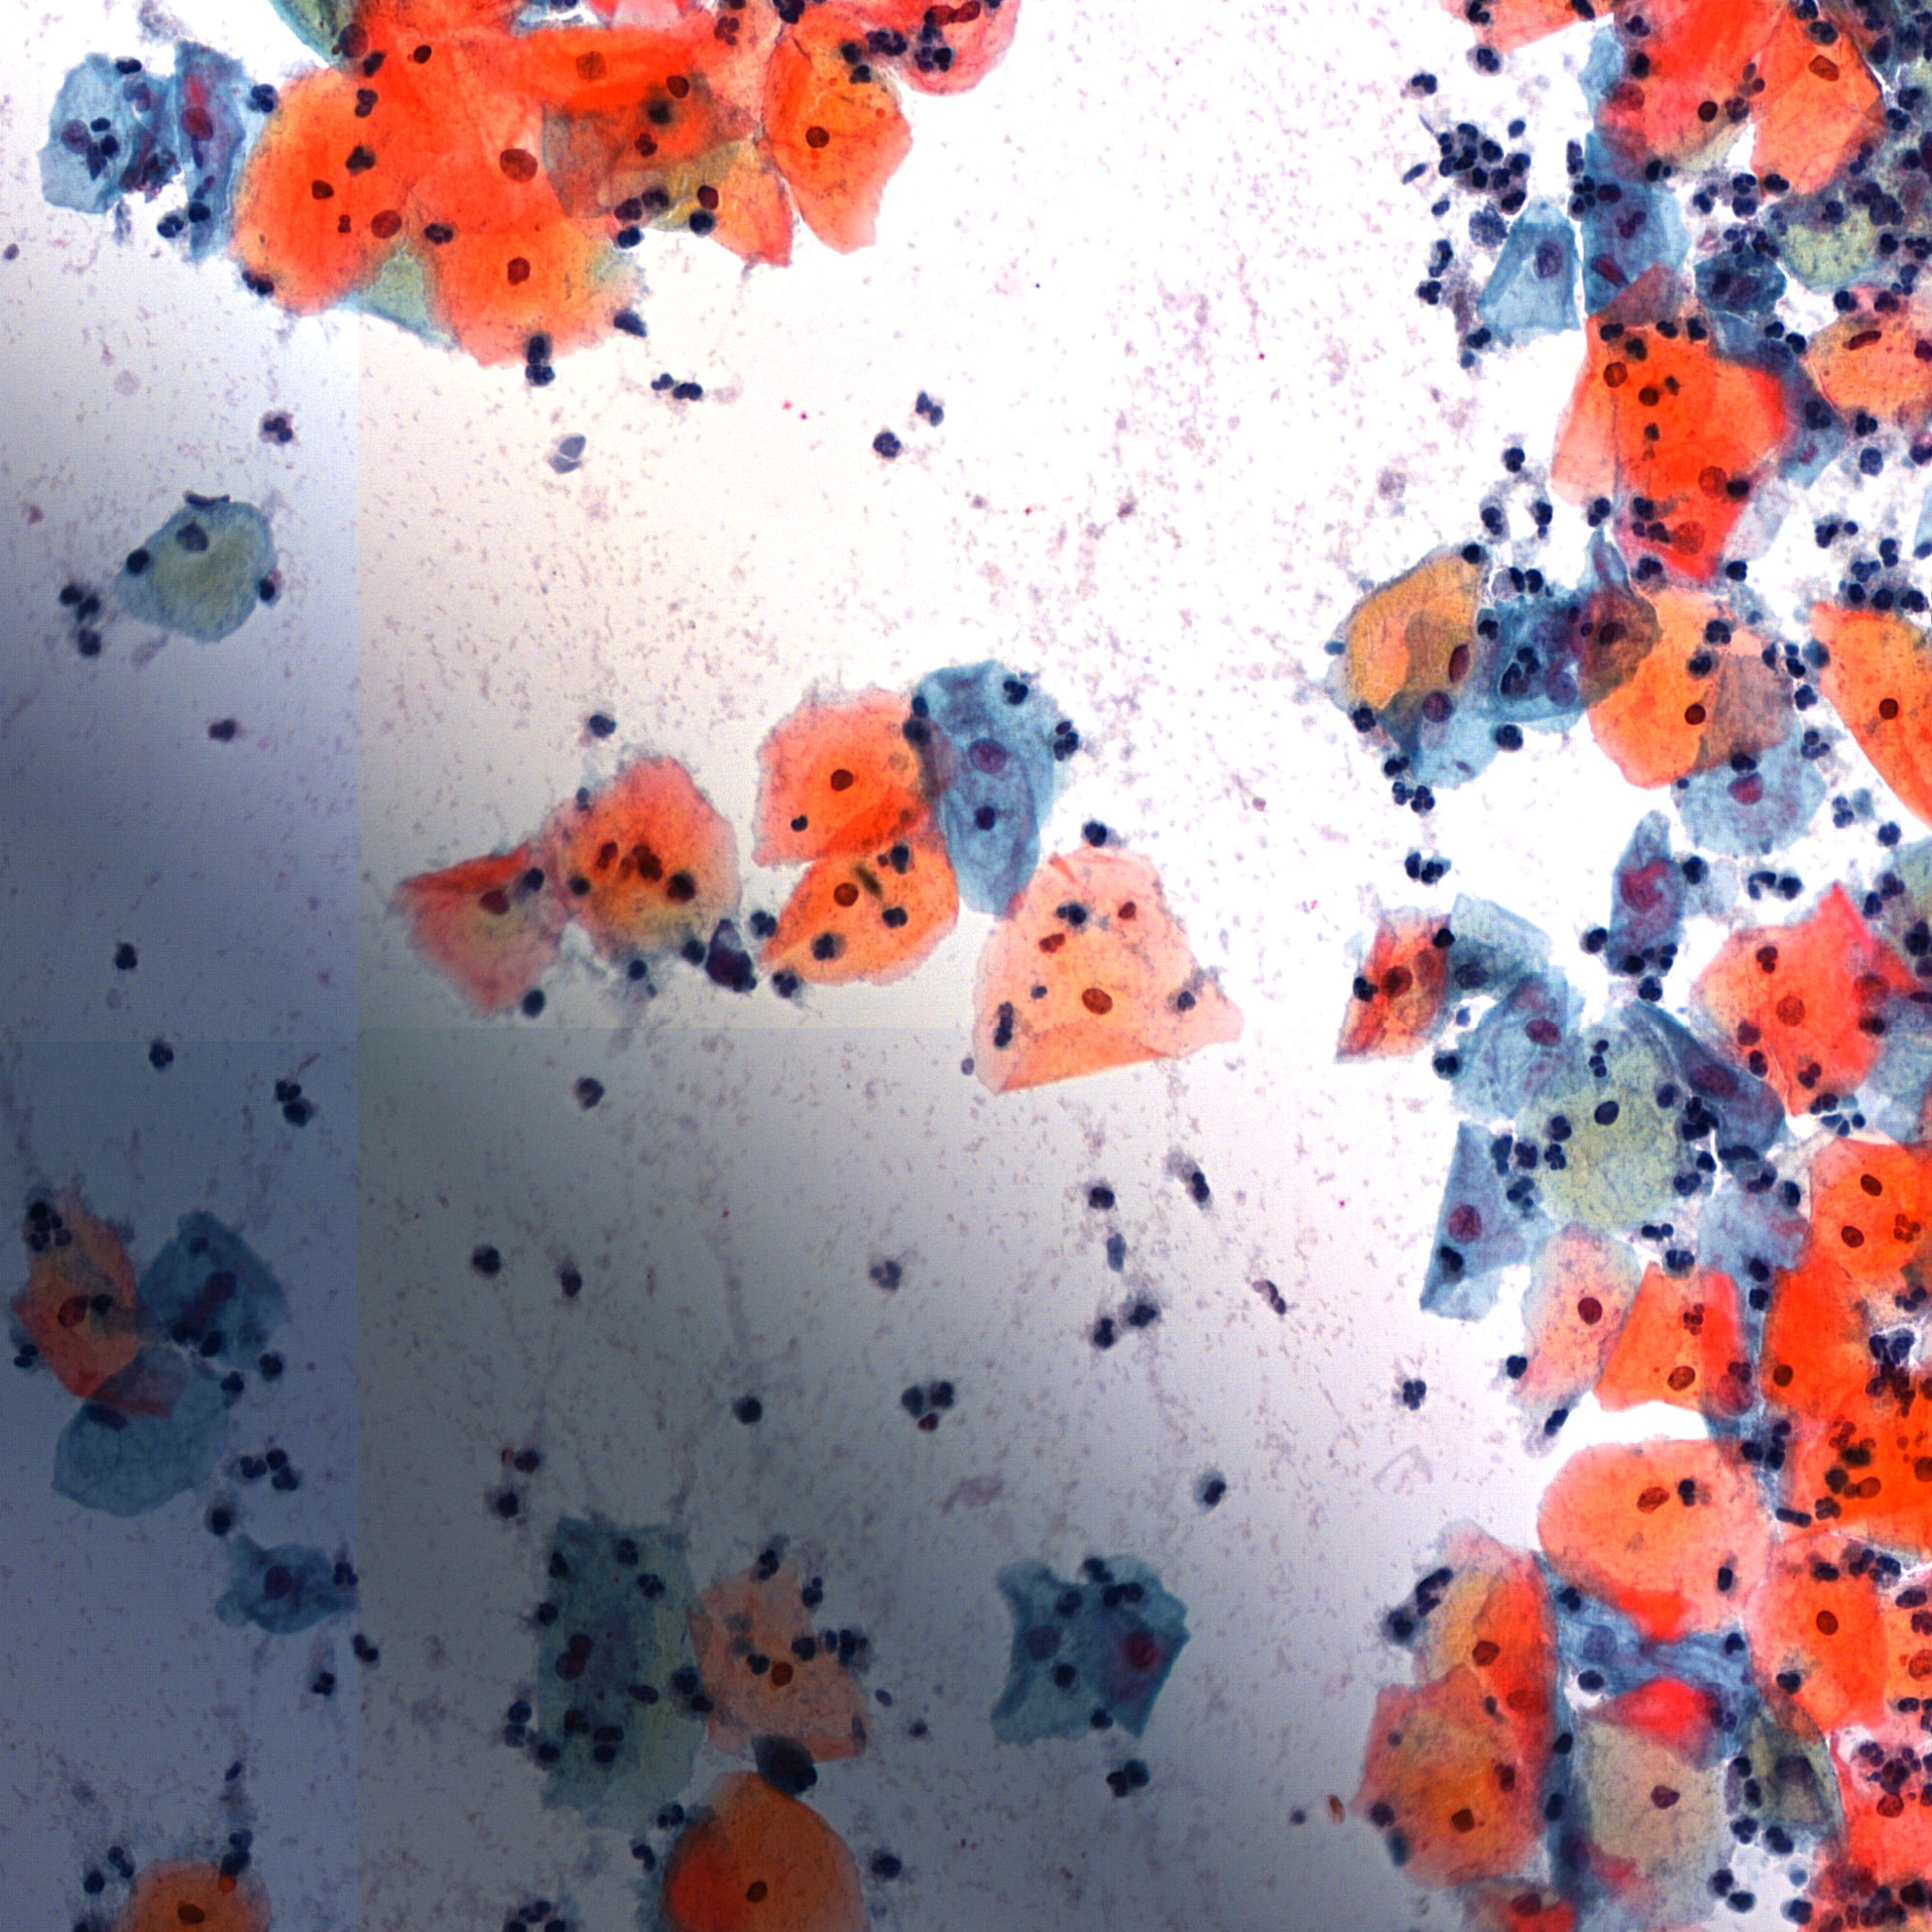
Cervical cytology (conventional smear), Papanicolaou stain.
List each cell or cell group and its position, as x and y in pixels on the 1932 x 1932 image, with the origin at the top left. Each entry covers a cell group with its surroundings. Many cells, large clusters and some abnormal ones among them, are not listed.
No epithelial abnormality (NILM): x=326, y=23; x=1496, y=671; x=1752, y=747; x=984, y=788; x=1909, y=907; x=1909, y=1061; x=1490, y=1225